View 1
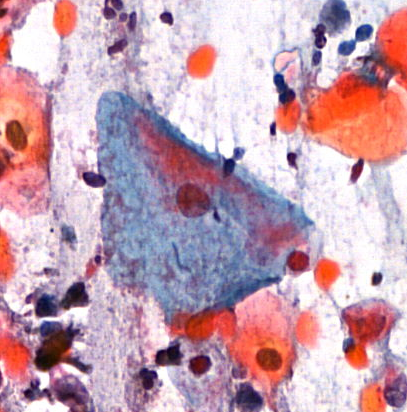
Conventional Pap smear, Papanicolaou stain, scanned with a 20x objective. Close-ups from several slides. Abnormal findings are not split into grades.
Classified as normal cells (NILM).
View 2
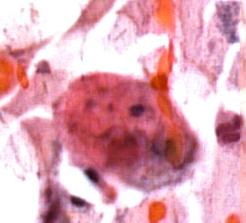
Interpretation: not interpretable.
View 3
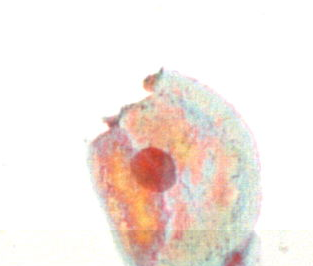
Seen here: epithelial cell abnormality.
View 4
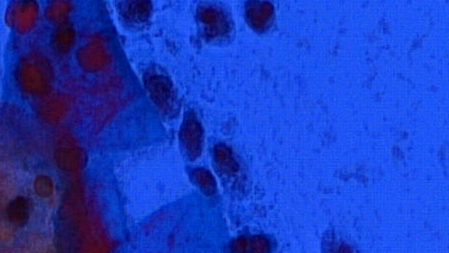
Interpretation: not interpretable.
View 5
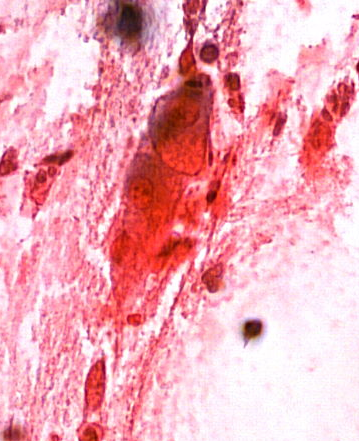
Classified as not interpretable.
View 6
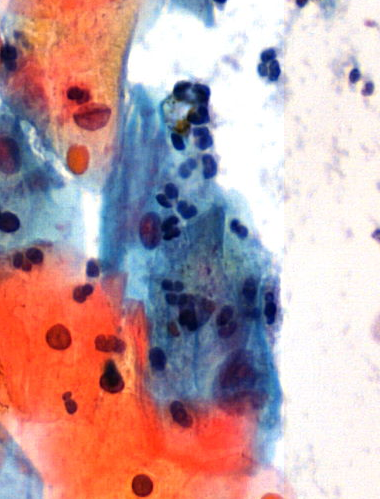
Read as not interpretable.